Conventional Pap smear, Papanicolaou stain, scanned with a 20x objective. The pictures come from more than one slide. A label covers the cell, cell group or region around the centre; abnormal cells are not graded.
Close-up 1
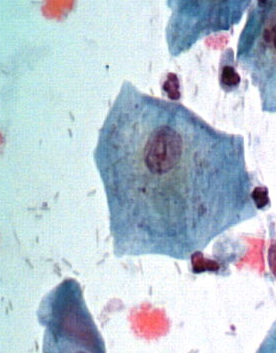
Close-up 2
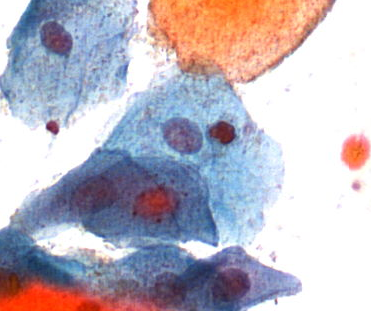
Close-up 1: negative for intraepithelial lesion or malignancy (NILM)
Close-up 2: abnormal cells (epithelial cell abnormality)